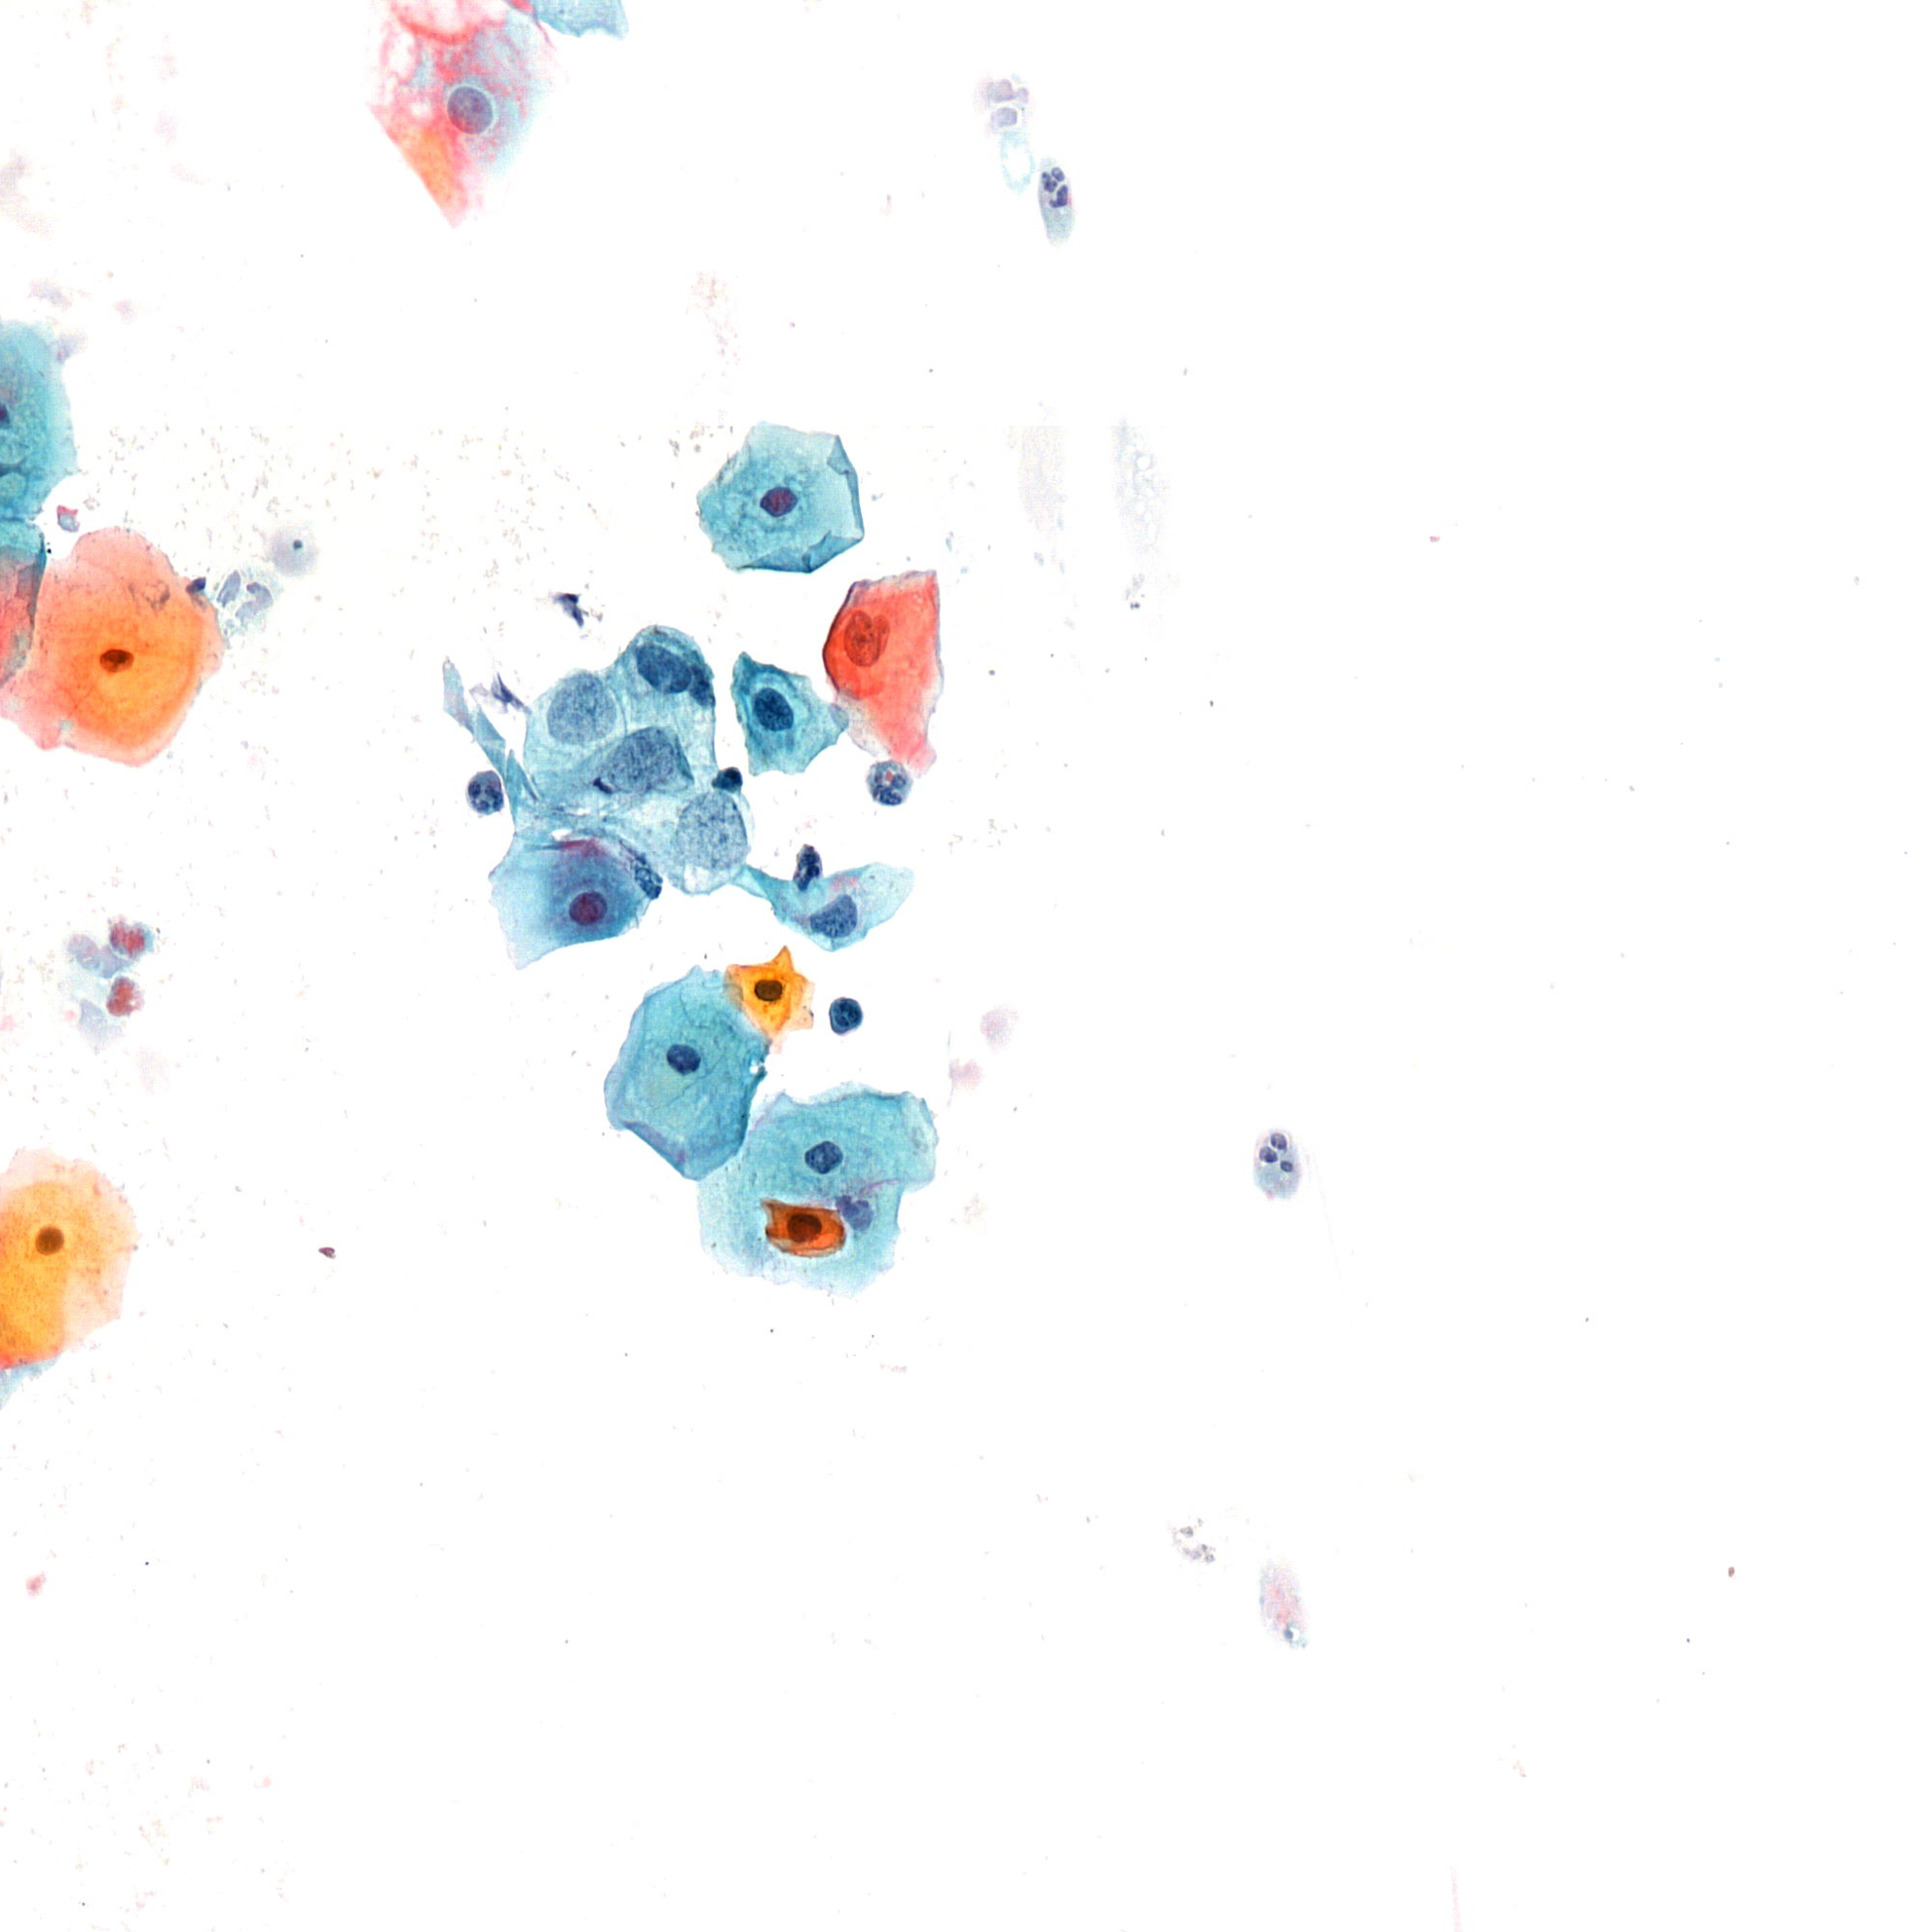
Papanicolaou-stained cervical smear.
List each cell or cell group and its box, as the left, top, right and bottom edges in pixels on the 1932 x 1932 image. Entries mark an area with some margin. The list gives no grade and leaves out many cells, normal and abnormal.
Abnormal epithelial cells: left=729, top=485, right=1037, bottom=806; left=648, top=570, right=928, bottom=863; left=591, top=712, right=848, bottom=963; left=675, top=785, right=981, bottom=1026
Normal cells (NILM): left=303, top=0, right=585, bottom=306; left=0, top=1075, right=218, bottom=1428